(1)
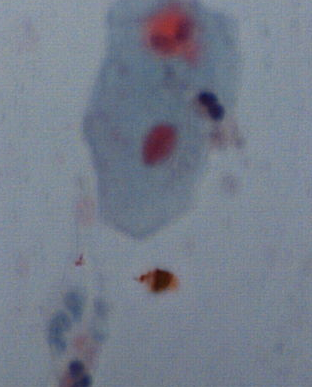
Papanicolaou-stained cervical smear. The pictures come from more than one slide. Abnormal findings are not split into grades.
{"screening_result": "not interpretable"}
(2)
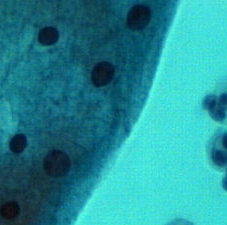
{"screening_result": "normal cells (NILM)"}
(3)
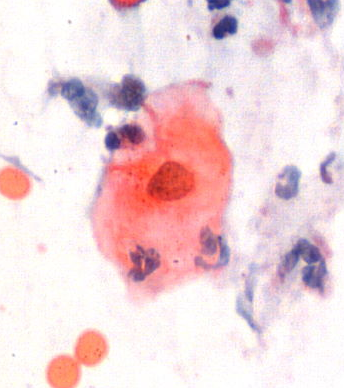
{"screening_result": "abnormal cells (epithelial cell abnormality)"}